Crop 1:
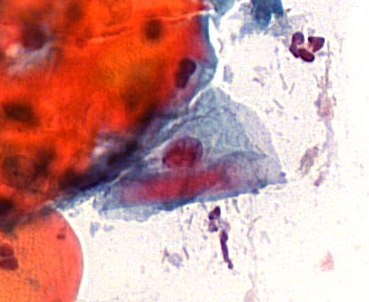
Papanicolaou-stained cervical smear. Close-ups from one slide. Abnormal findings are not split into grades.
{"screening_result": "normal cells (NILM)"}
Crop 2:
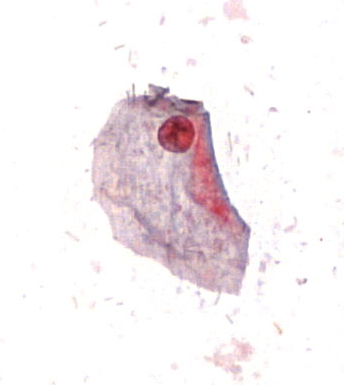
{"screening_result": "normal cells (NILM)"}
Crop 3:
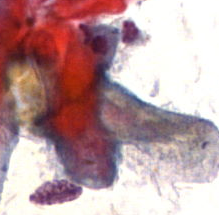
{"screening_result": "not interpretable"}
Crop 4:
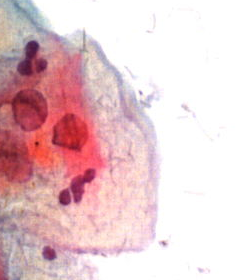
{"screening_result": "normal cells (NILM)"}